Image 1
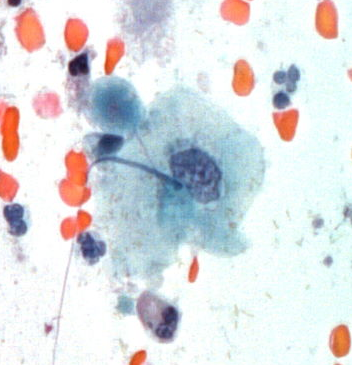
Cervical cytology (conventional smear), Papanicolaou stain.
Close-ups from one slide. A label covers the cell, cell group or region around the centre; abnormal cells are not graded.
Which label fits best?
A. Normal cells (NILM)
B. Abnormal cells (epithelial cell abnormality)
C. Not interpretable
B. Abnormal cells (epithelial cell abnormality)
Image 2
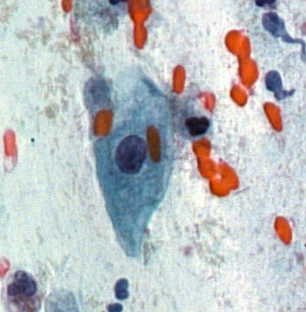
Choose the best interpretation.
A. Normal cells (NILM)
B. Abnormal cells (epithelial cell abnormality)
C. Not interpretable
A. Normal cells (NILM)